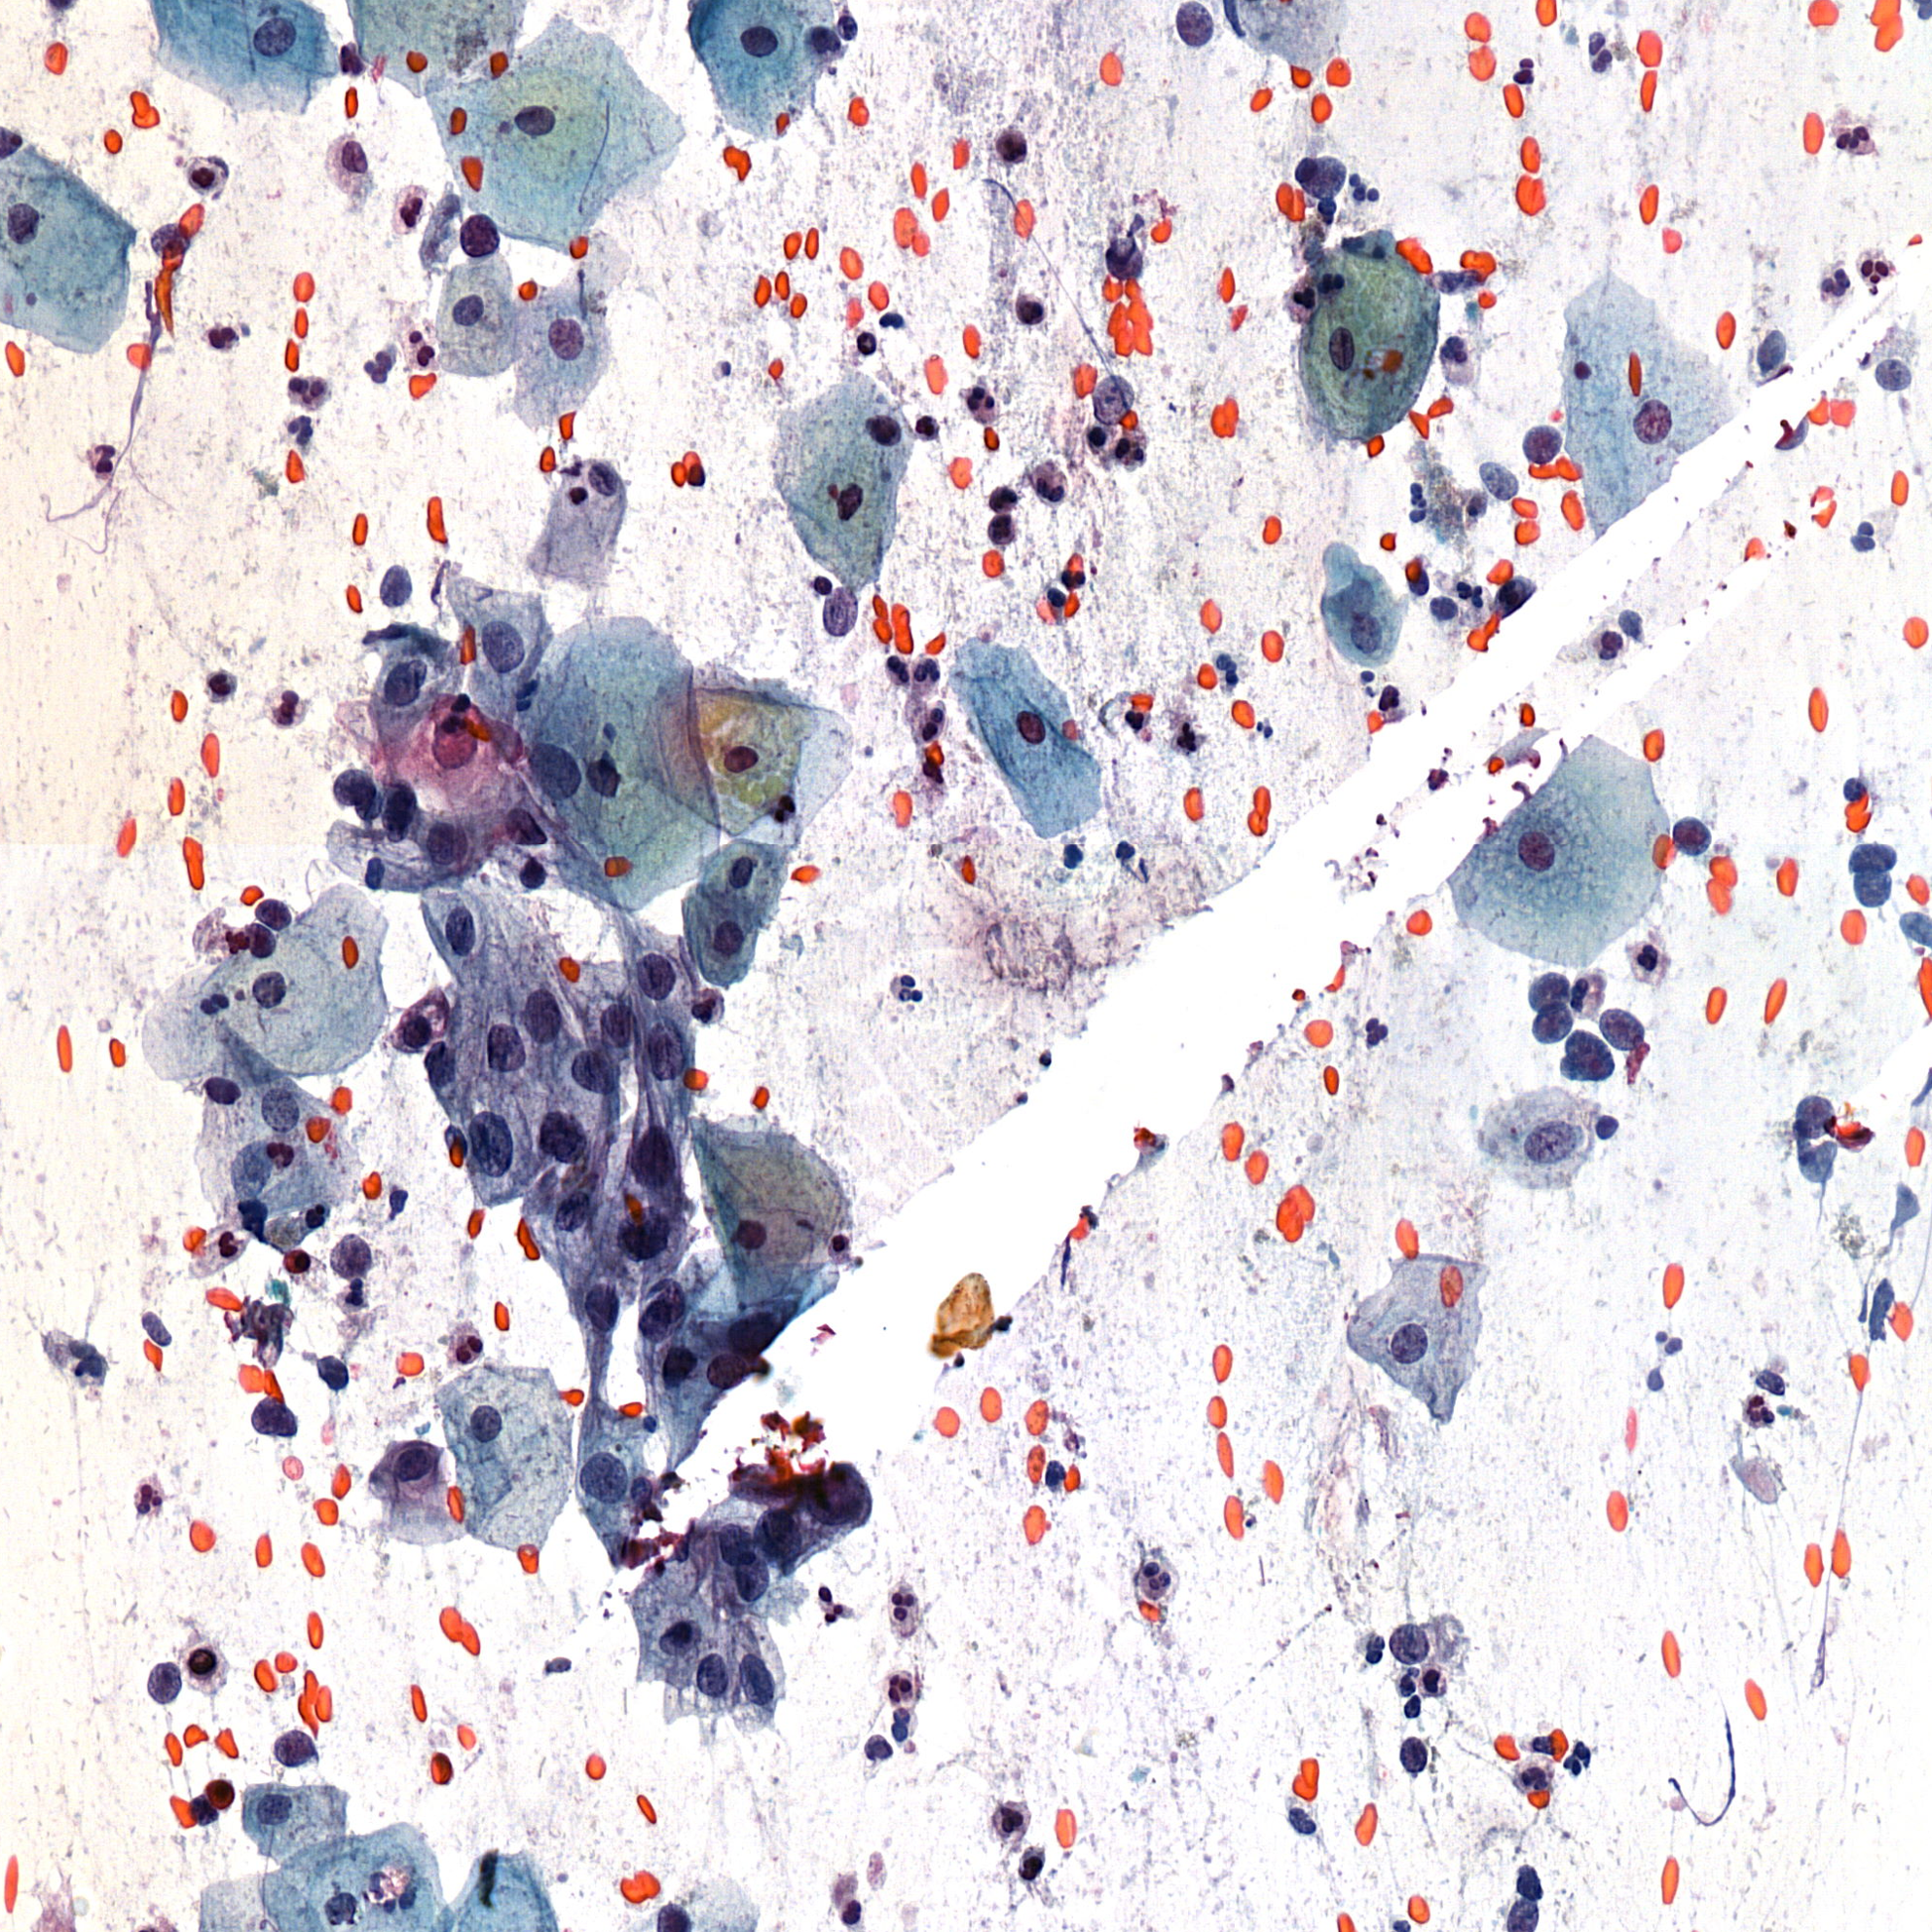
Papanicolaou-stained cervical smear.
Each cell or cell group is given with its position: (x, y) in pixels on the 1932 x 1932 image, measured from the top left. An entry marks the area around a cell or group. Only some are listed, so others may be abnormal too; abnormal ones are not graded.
- (252, 43): normal, NILM
- (764, 61): normal, NILM
- (59, 251): normal, NILM
- (522, 351): normal, NILM
- (1624, 403): normal, NILM
- (847, 485): normal, NILM
- (1368, 614): normal, NILM
- (454, 706): abnormal epithelial cells
- (1028, 738): normal, NILM
- (1405, 1360): normal, NILM